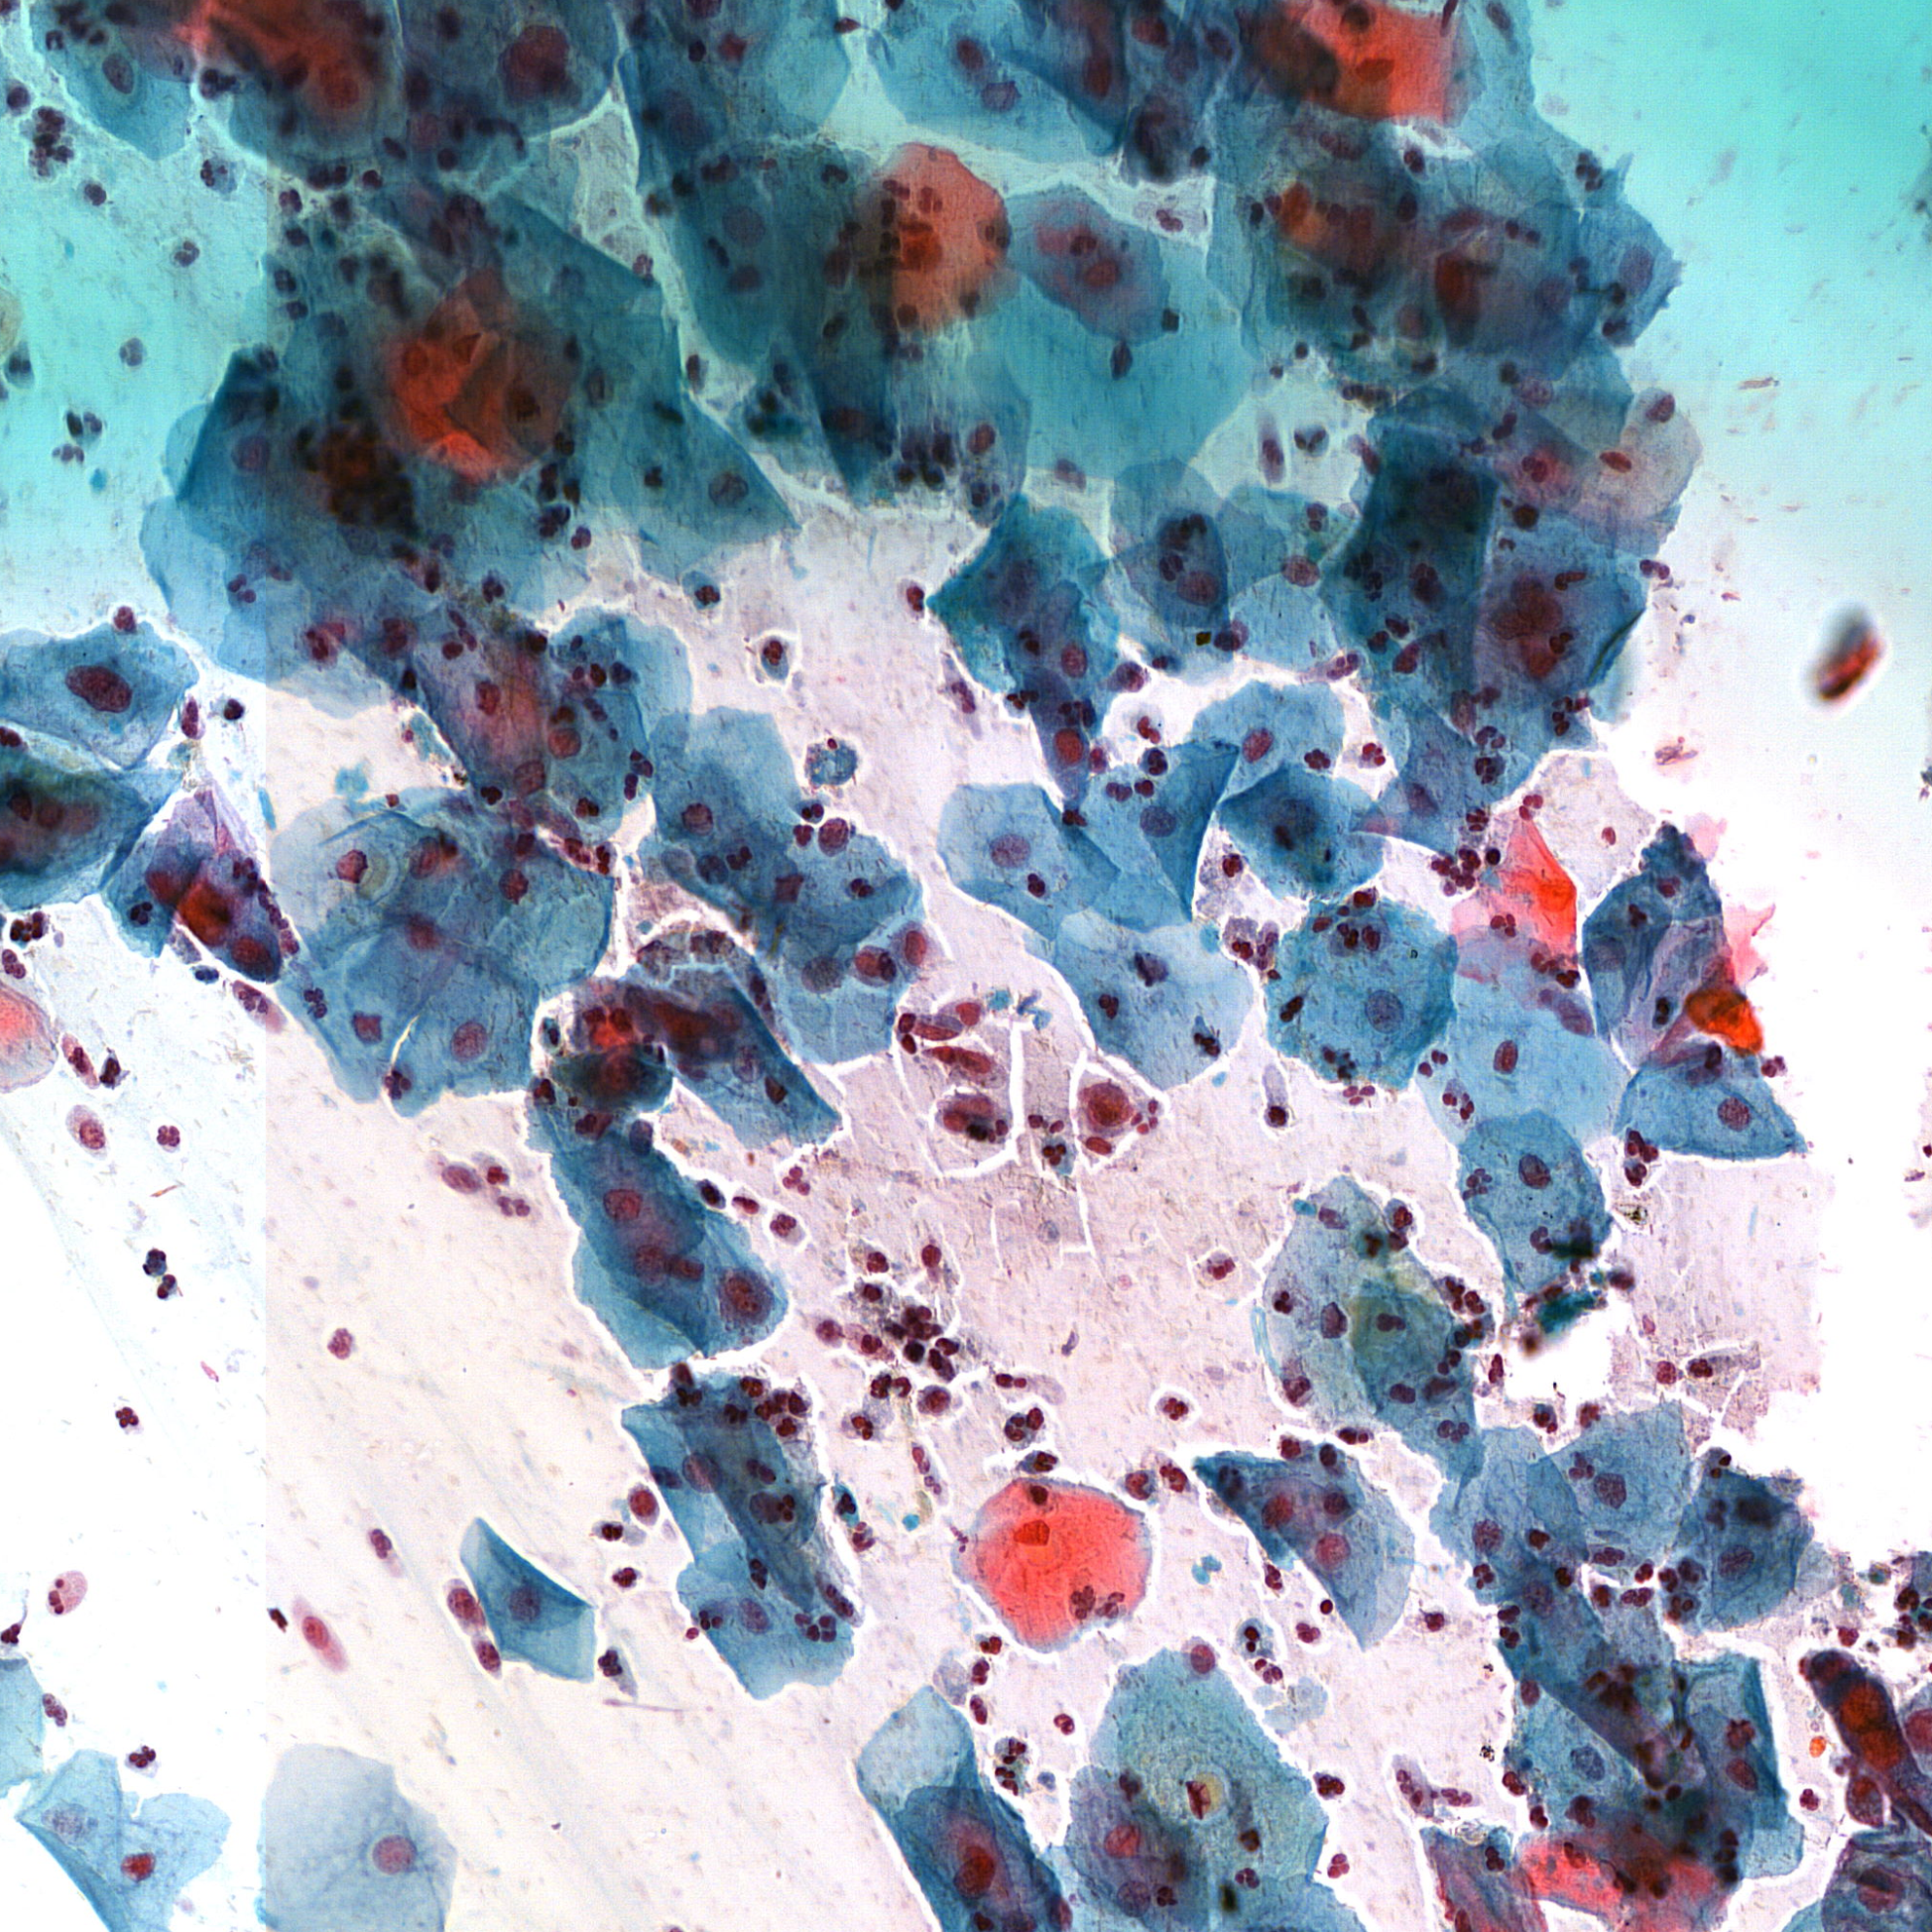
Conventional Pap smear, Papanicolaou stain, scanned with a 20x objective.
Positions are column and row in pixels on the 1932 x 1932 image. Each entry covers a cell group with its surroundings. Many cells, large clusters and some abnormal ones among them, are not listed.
No epithelial abnormality (NILM): column 1004, row 83; column 1580, row 572; column 744, row 1538; column 1063, row 1564; column 543, row 1616; column 929, row 1766; column 351, row 1818